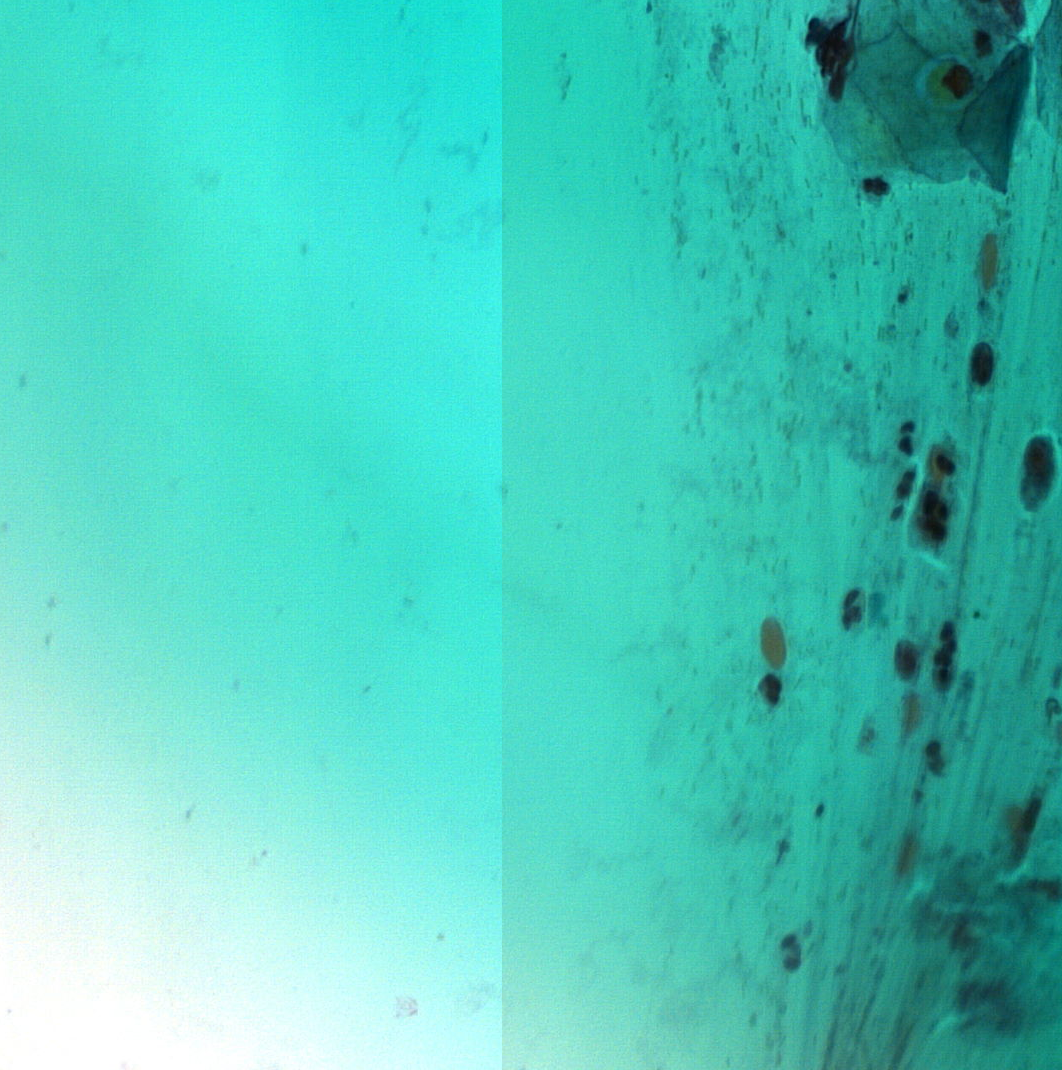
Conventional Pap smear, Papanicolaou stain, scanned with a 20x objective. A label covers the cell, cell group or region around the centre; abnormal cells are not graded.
Classified as unsuitable for assessment.